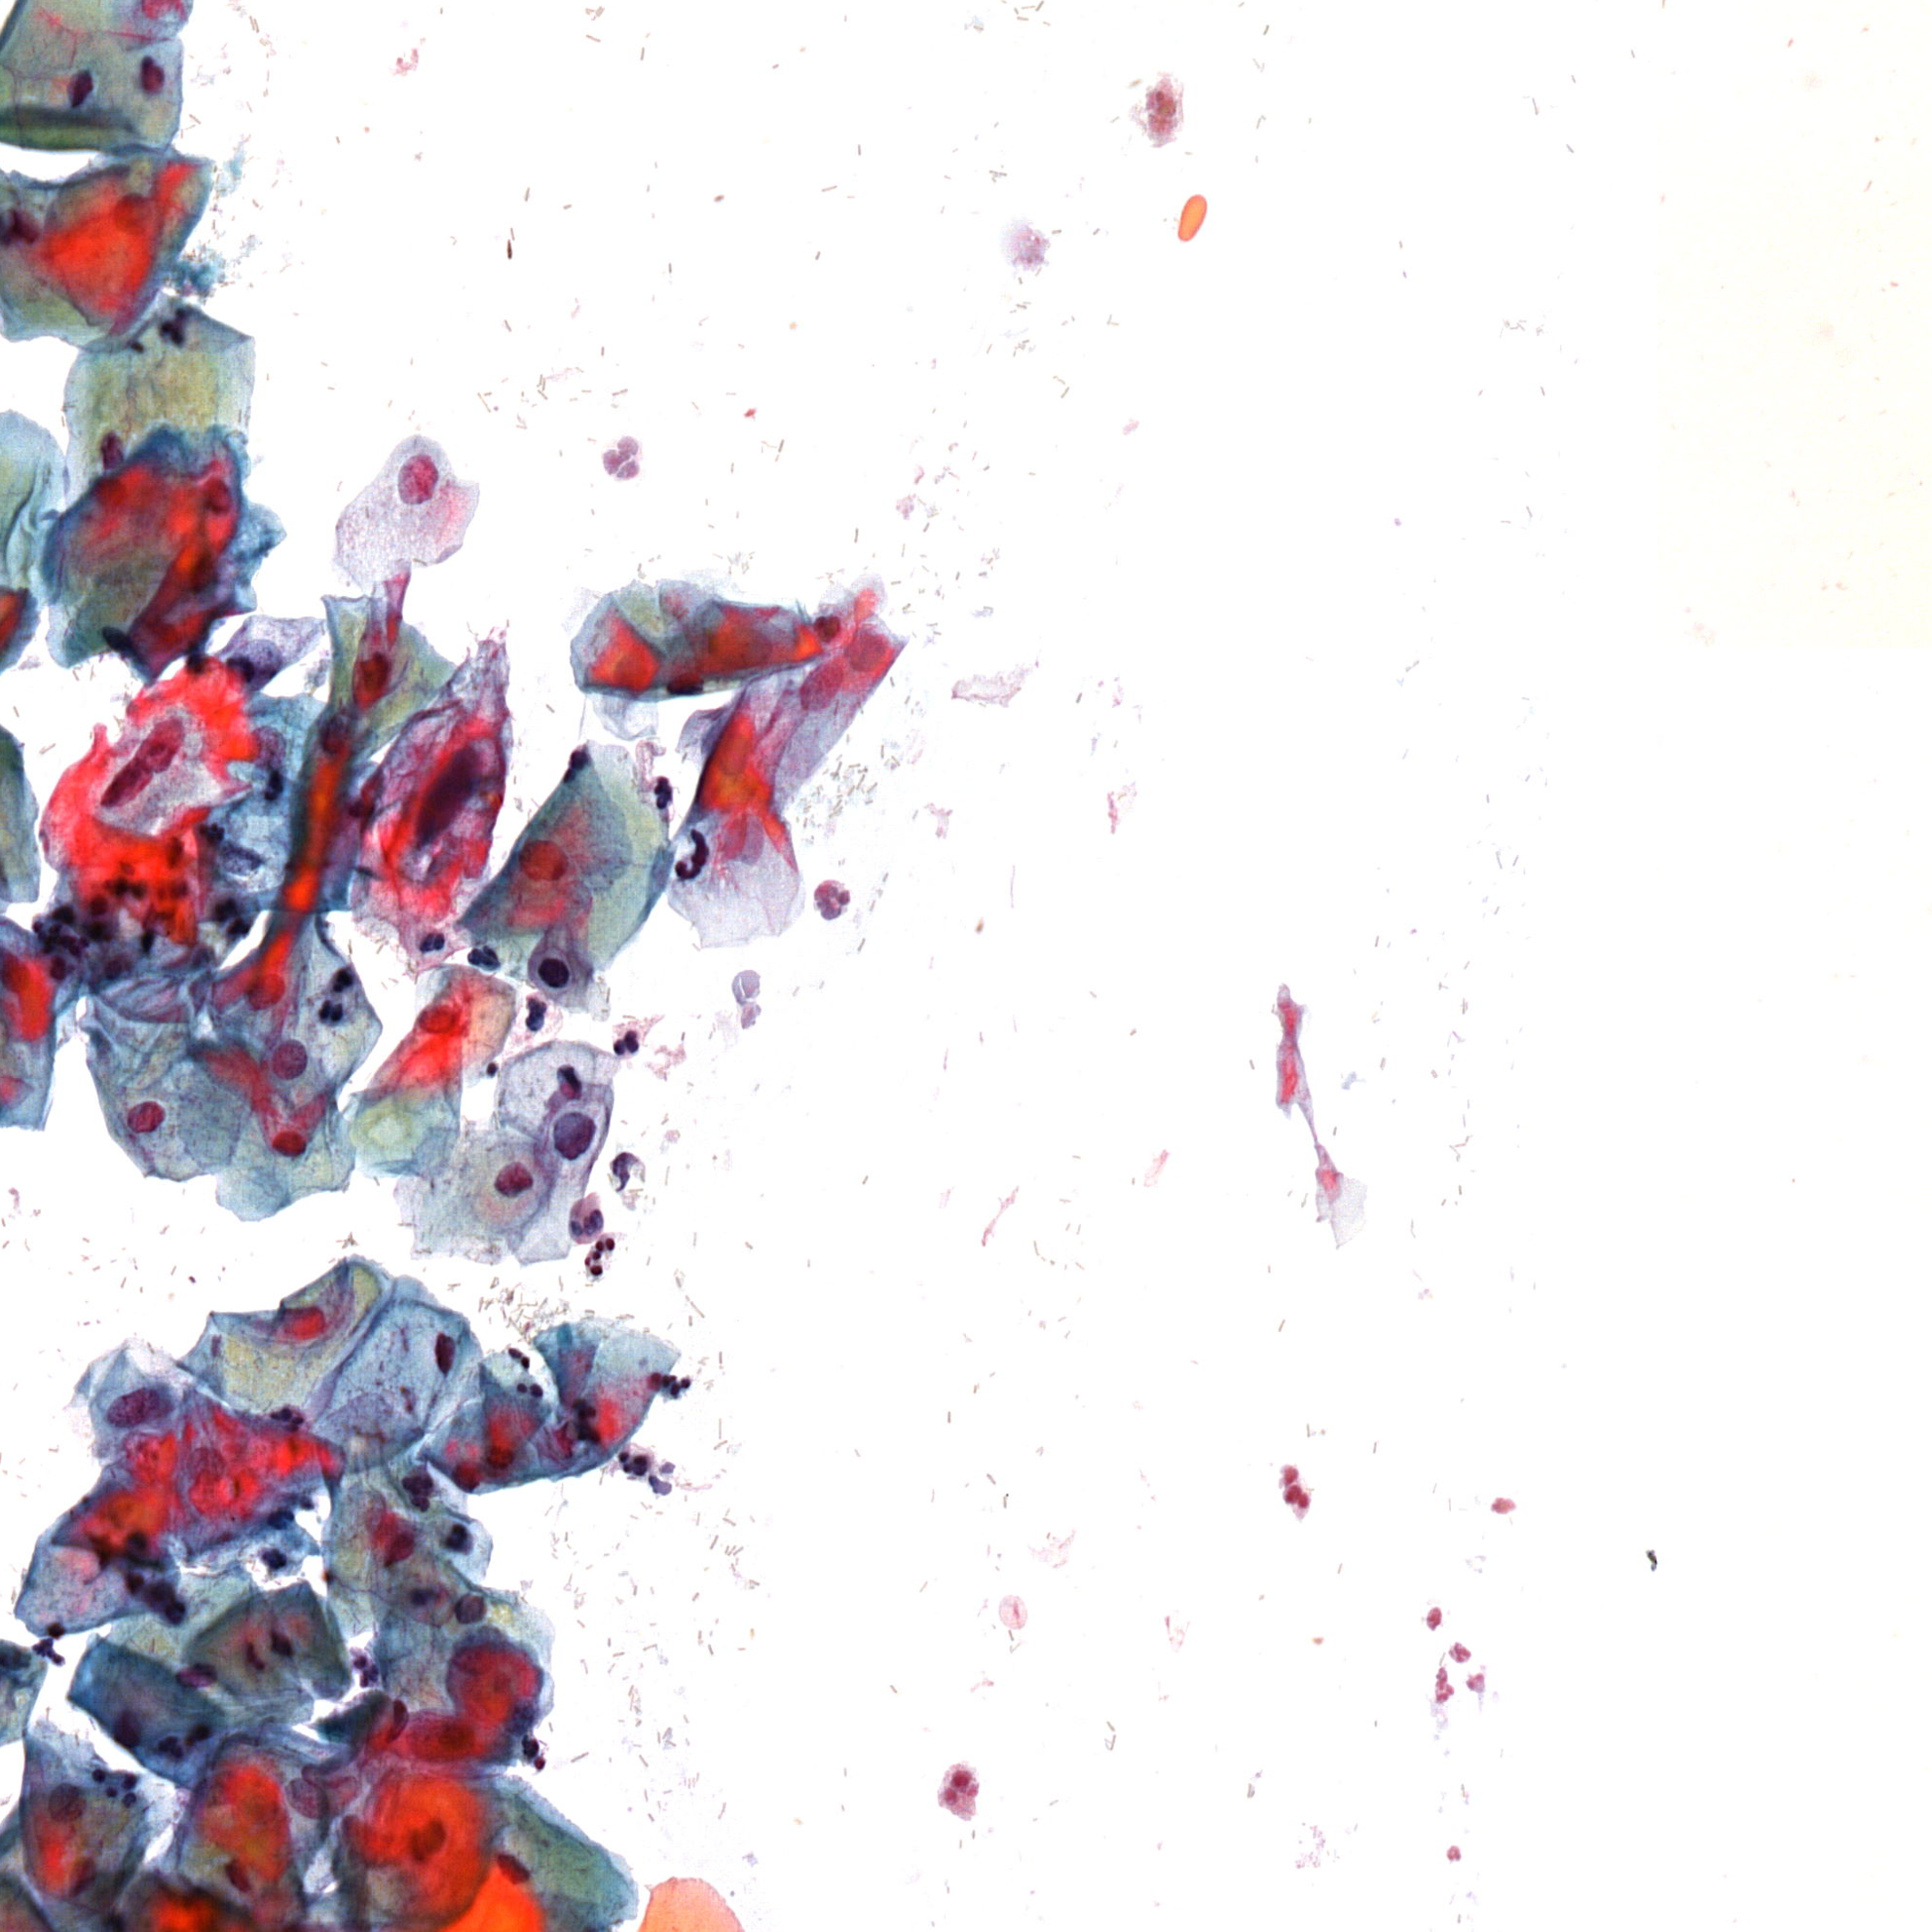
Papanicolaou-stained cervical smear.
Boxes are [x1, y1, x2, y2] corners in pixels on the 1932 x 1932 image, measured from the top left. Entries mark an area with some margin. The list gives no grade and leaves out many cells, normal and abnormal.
1. Epithelial cell abnormality: [603, 607, 913, 918]
2. Not suitable for evaluation: [0, 721, 255, 1009]
3. Not suitable for evaluation: [32, 1793, 353, 1932]